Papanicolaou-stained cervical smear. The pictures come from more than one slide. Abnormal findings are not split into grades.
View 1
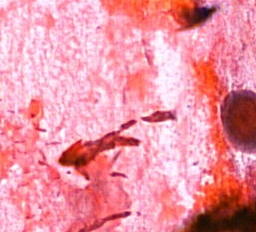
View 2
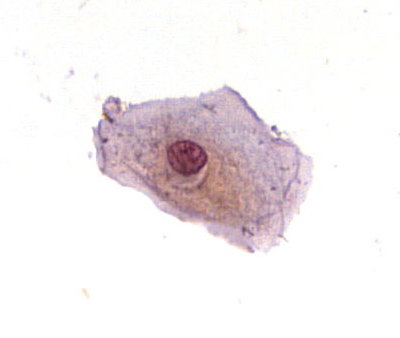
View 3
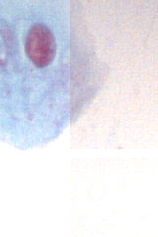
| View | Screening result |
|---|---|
| 1 | unsuitable for assessment |
| 2 | no epithelial abnormality (NILM) |
| 3 | no epithelial abnormality (NILM) |